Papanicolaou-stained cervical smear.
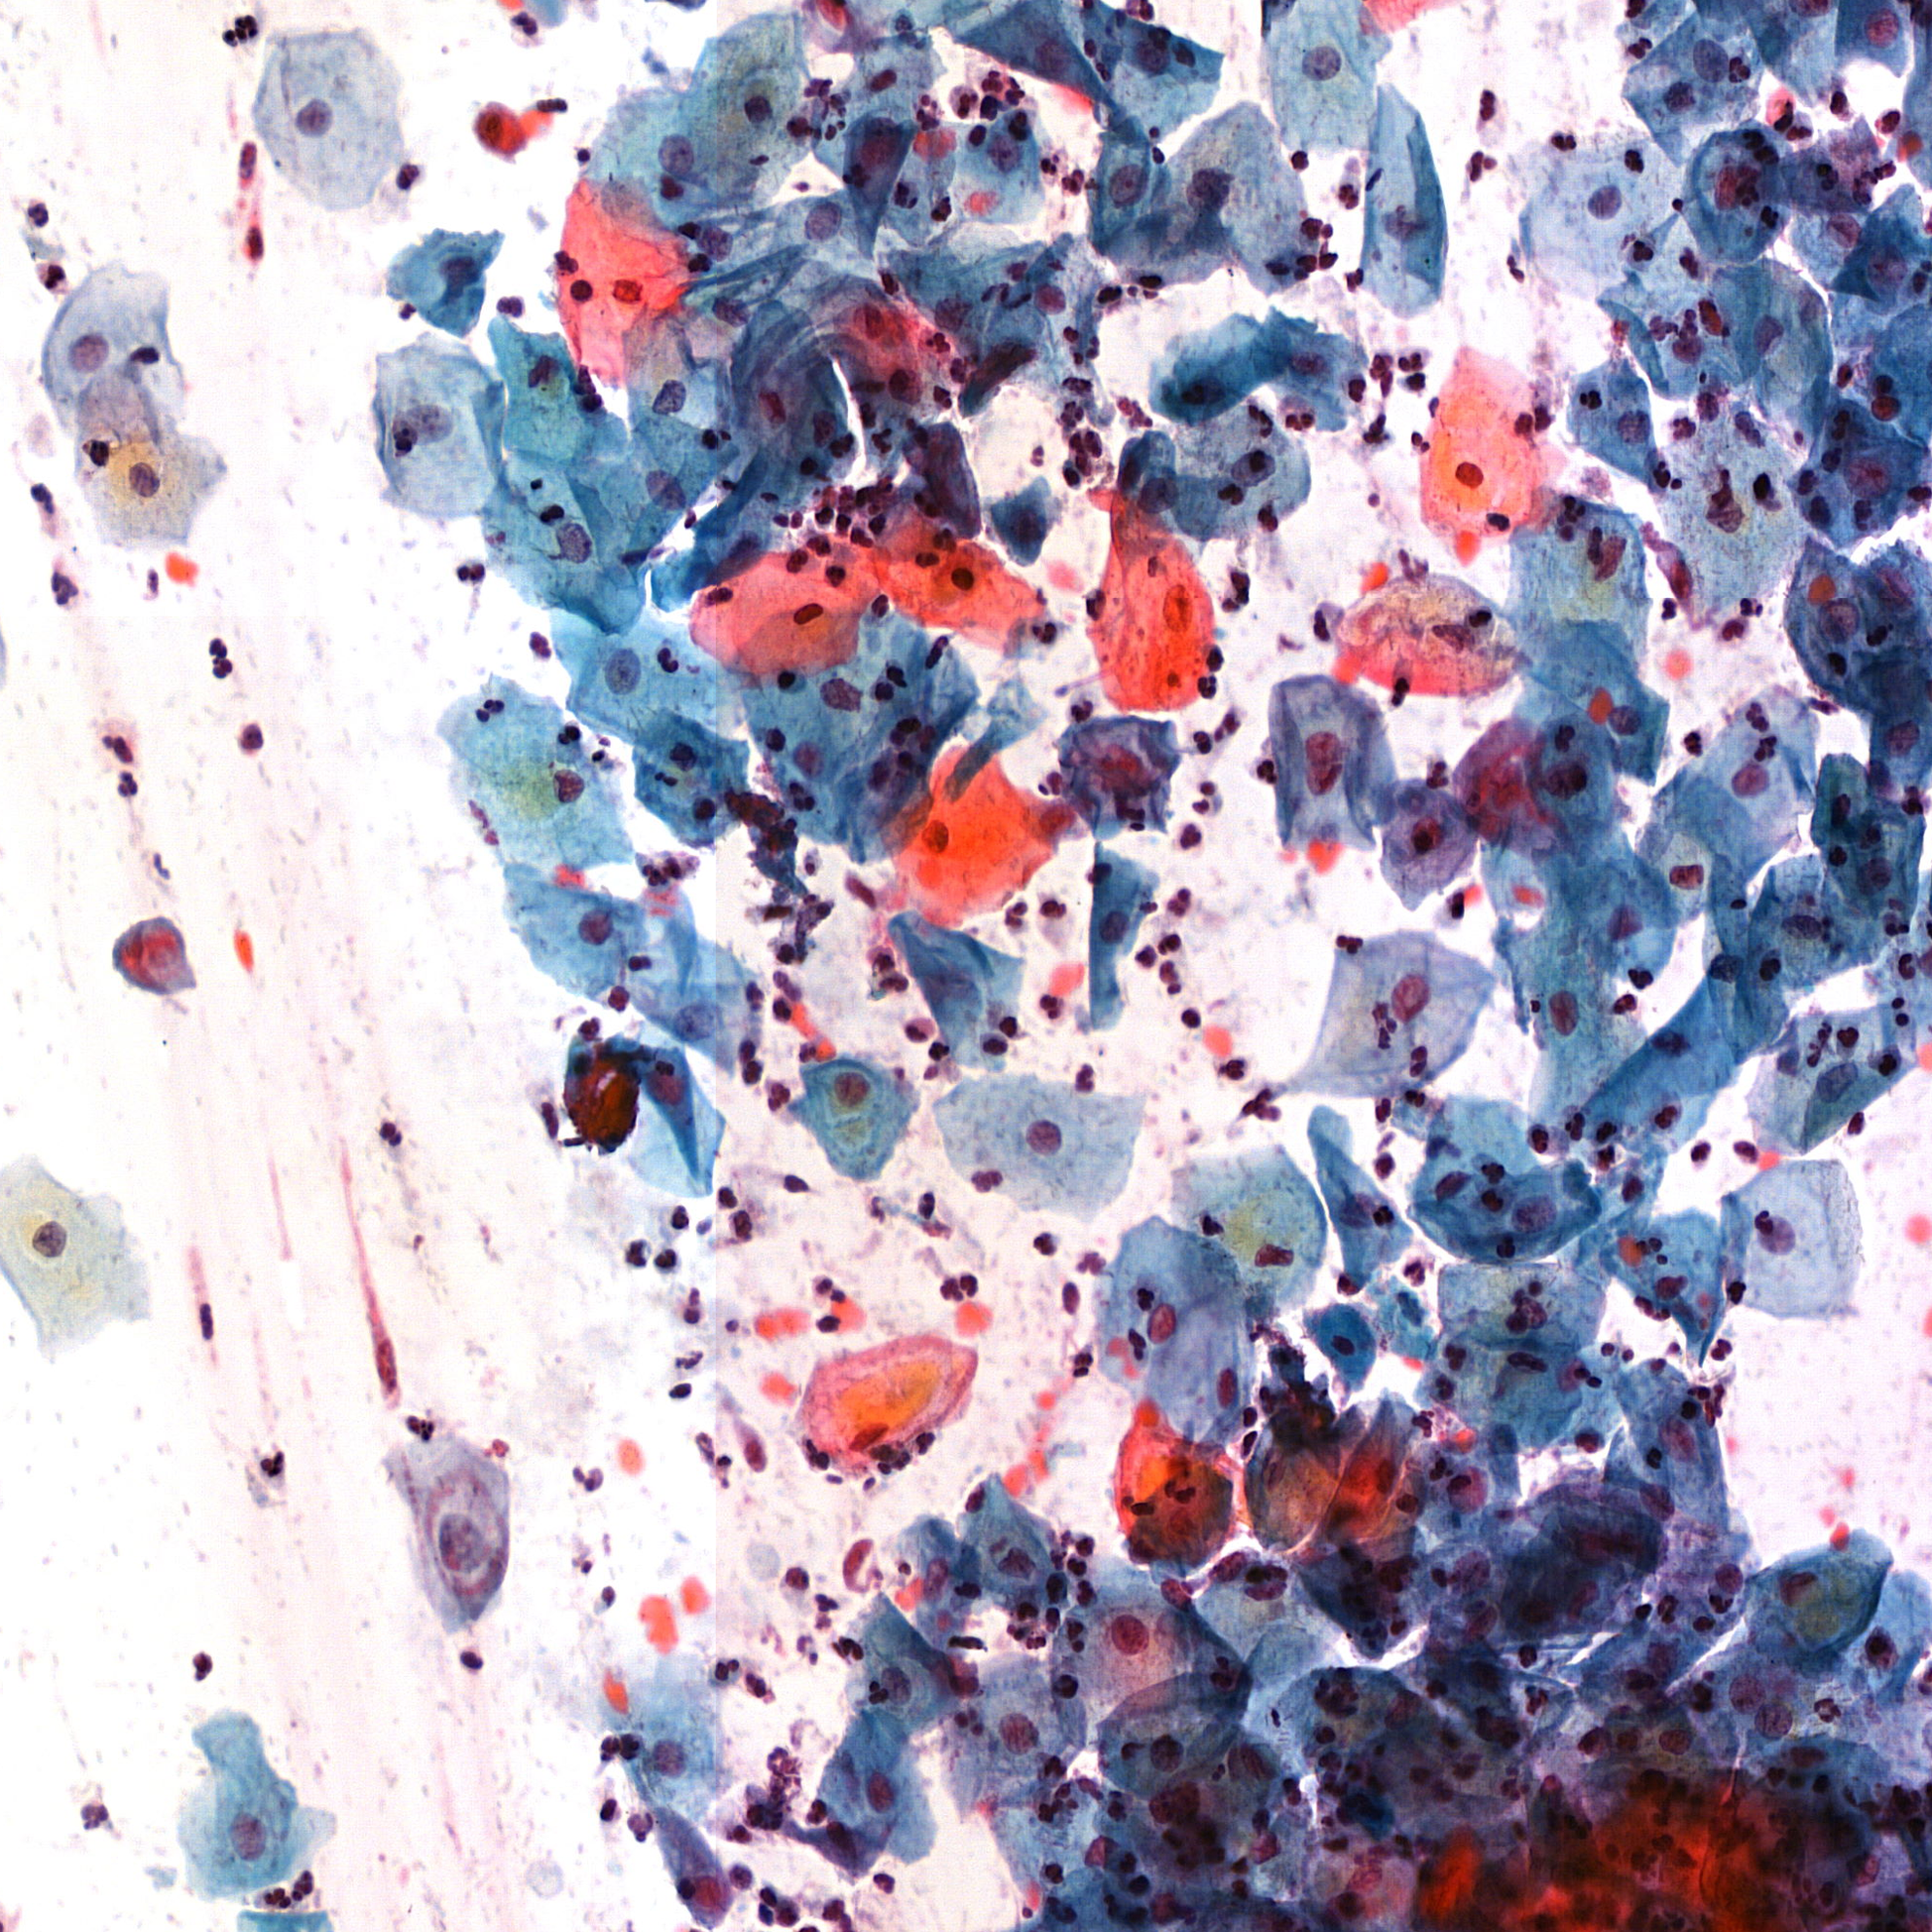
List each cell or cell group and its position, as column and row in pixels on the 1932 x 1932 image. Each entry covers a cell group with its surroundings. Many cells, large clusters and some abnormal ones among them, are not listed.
Abnormal epithelial cells: column 453, row 1530
Normal cells (NILM): column 329, row 135; column 1592, row 213; column 443, row 282; column 1735, row 304; column 143, row 407; column 1248, row 429; column 1871, row 642; column 842, row 723; column 1341, row 763; column 1400, row 1019; column 851, row 1117; column 1042, row 1142; column 1209, row 1280; column 1836, row 1605; column 672, row 1740; column 254, row 1787